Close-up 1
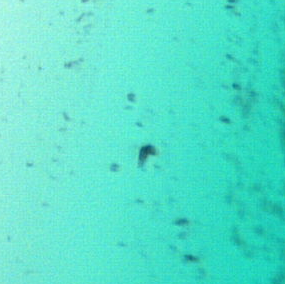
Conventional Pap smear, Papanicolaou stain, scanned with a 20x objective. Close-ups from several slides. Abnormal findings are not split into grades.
Screening result: not interpretable
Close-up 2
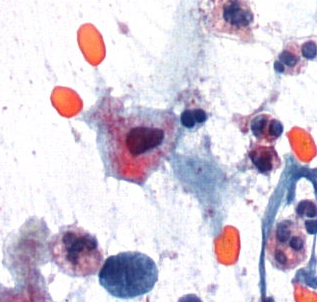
Screening result: abnormal cells (epithelial cell abnormality)
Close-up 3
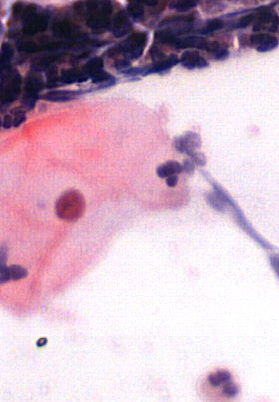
Screening result: normal, NILM
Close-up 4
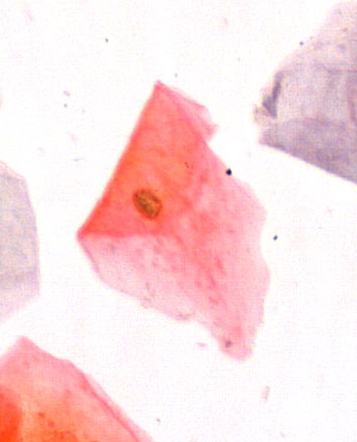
Screening result: normal, NILM
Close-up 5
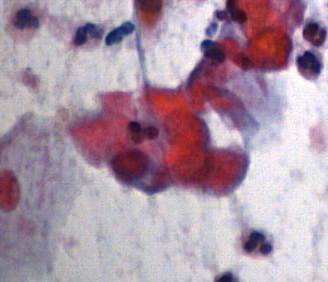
Screening result: not interpretable